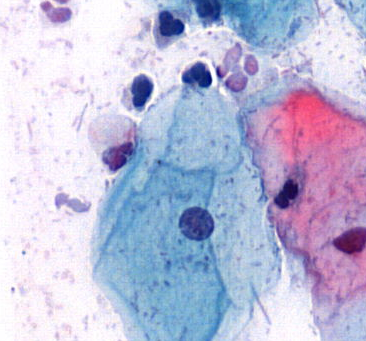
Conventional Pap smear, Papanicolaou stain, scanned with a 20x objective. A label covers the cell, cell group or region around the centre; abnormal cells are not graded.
Screening result: normal, NILM